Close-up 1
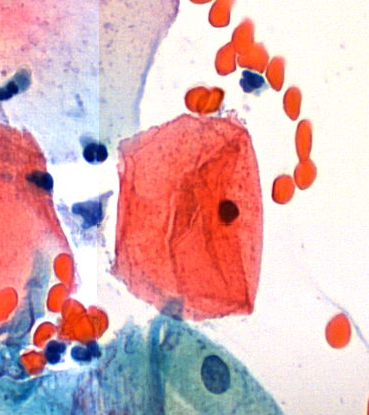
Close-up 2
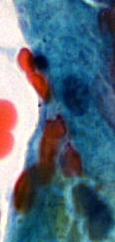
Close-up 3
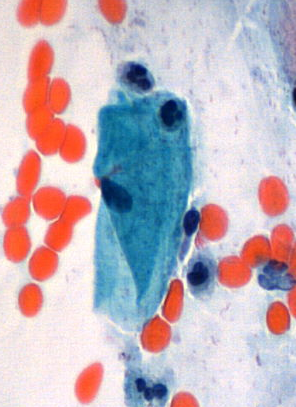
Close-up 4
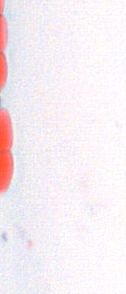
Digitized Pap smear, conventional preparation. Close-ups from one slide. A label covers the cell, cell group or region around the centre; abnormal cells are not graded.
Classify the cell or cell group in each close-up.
Close-up 1: normal cells (NILM)
Close-up 2: unsuitable for assessment
Close-up 3: normal cells (NILM)
Close-up 4: unsuitable for assessment